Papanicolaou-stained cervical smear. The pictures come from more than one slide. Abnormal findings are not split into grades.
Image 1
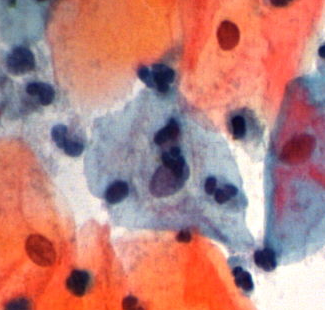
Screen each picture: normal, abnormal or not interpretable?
Interpretation: not interpretable.
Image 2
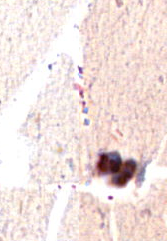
Seen here: not interpretable.
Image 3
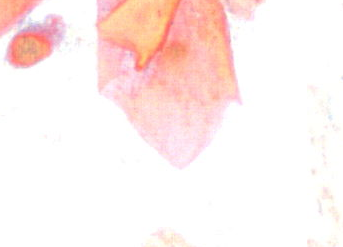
Not interpretable.
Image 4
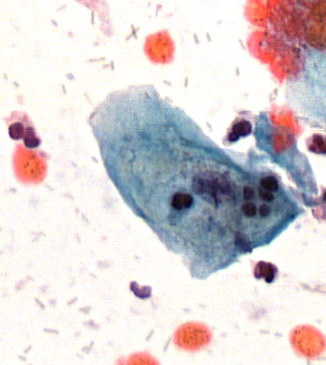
Read as normal, NILM.
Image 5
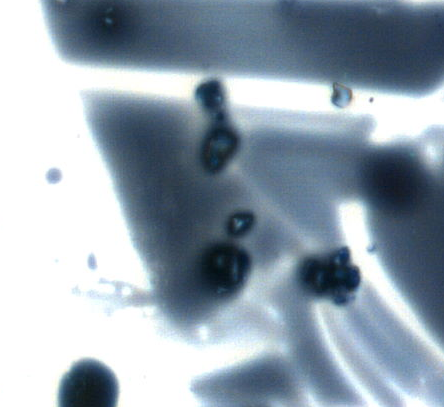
Seen here: not interpretable.